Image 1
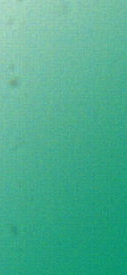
Conventional Pap smear, Papanicolaou stain, scanned with a 20x objective.
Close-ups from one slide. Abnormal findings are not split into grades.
Read as not interpretable.
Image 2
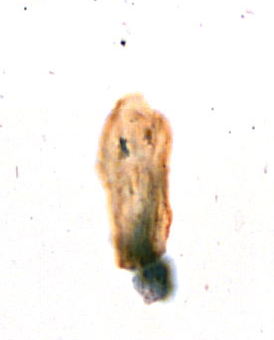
Classified as not interpretable.
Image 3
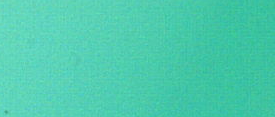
Not interpretable.
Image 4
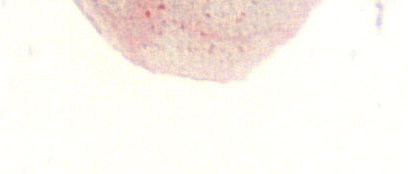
Not interpretable.